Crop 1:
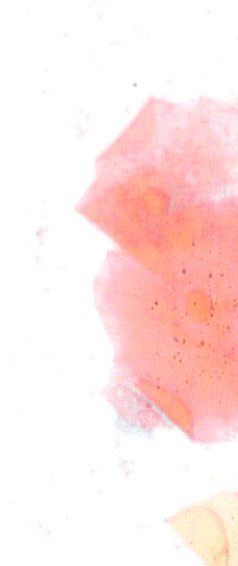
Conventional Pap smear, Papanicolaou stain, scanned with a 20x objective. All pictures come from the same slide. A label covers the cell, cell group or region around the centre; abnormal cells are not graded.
{"screening_result": "not interpretable"}
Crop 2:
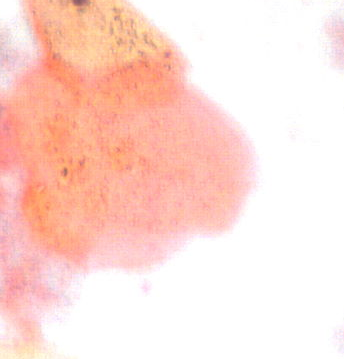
{"screening_result": "not interpretable"}
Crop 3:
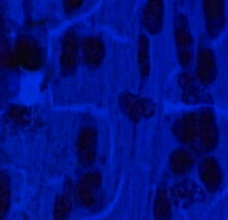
{"screening_result": "not interpretable"}